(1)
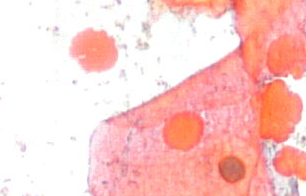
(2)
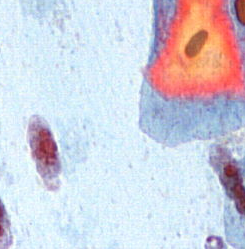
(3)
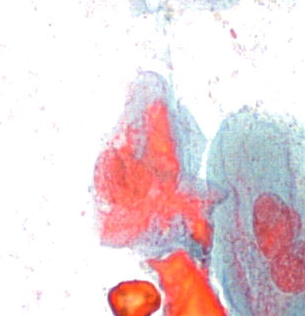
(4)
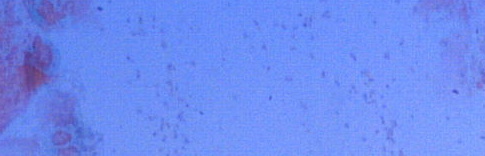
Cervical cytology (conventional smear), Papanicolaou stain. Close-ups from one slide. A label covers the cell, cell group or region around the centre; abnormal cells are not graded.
Image 1: not interpretable
Image 2: not interpretable
Image 3: abnormal epithelial cells
Image 4: not interpretable